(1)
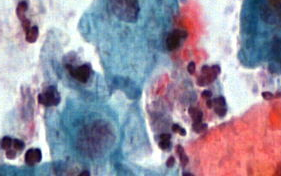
Cervical cytology (conventional smear), Papanicolaou stain.
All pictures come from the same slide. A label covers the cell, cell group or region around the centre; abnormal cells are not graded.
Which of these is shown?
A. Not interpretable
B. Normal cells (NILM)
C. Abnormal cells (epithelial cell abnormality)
B. Normal cells (NILM)
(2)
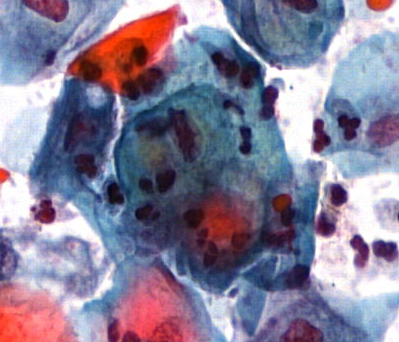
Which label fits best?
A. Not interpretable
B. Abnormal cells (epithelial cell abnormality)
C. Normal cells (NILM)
C. Normal cells (NILM)
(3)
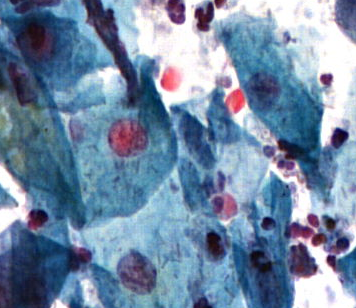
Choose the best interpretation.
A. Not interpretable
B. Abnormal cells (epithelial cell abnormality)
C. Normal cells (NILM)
B. Abnormal cells (epithelial cell abnormality)